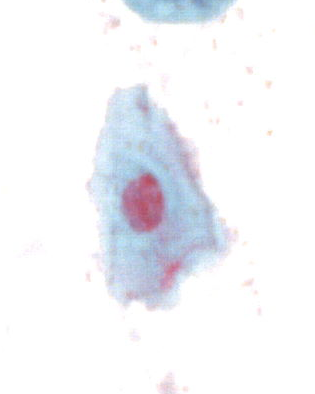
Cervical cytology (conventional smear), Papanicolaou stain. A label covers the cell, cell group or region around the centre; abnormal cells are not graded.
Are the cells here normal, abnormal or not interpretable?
Read as unsuitable for assessment.